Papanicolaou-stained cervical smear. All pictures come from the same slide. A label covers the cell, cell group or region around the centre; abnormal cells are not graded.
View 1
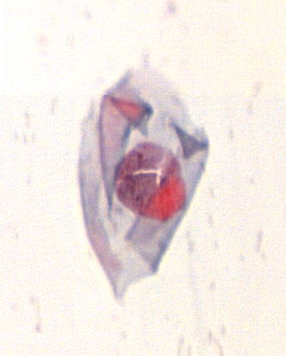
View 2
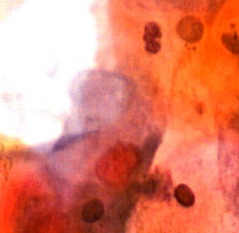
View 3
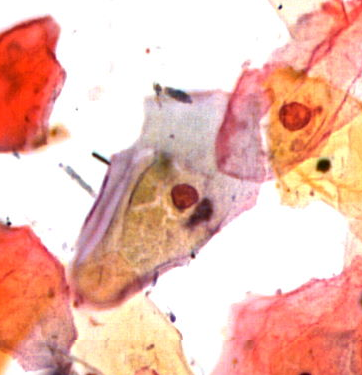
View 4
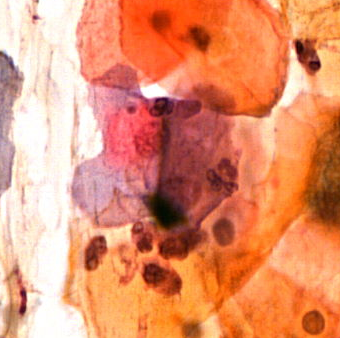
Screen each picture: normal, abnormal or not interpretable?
View 1: abnormal epithelial cells
View 2: normal, NILM
View 3: normal, NILM
View 4: normal, NILM